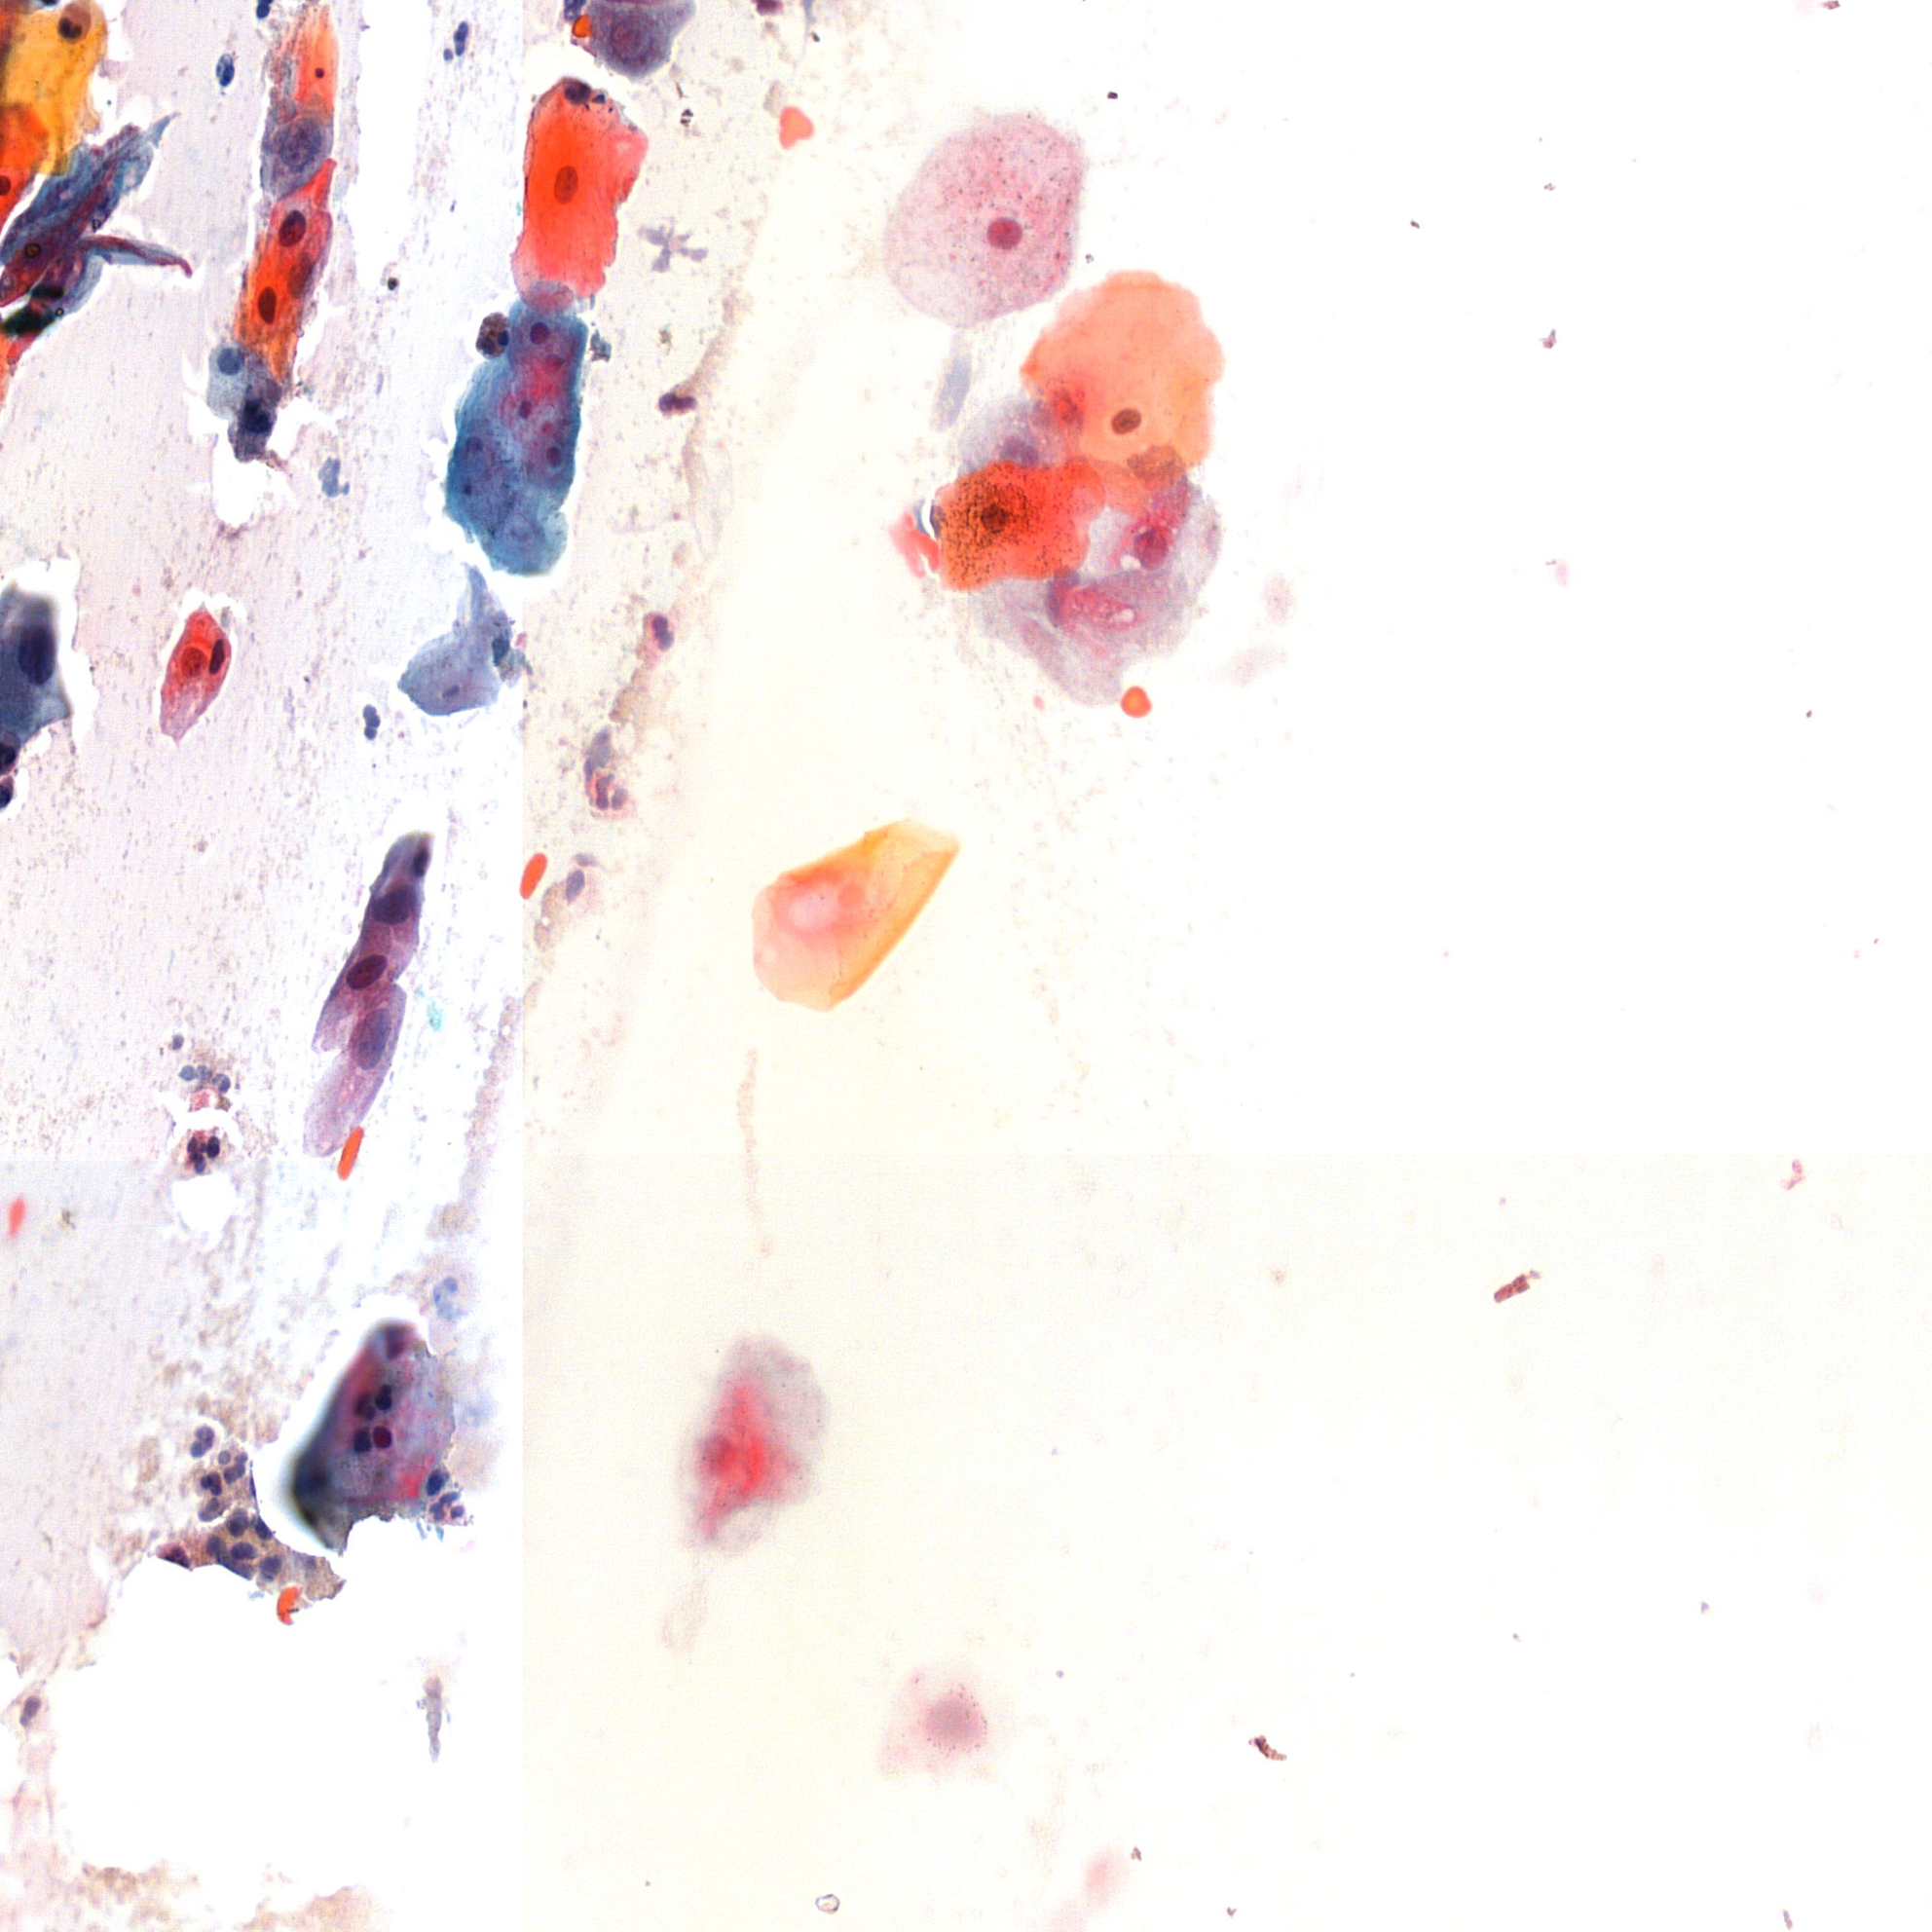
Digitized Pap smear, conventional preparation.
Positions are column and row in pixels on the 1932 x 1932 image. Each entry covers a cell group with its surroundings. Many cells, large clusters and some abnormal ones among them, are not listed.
Abnormal cells (epithelial cell abnormality): column 368, row 1025
Negative for intraepithelial lesion or malignancy (NILM): column 995, row 204; column 513, row 469